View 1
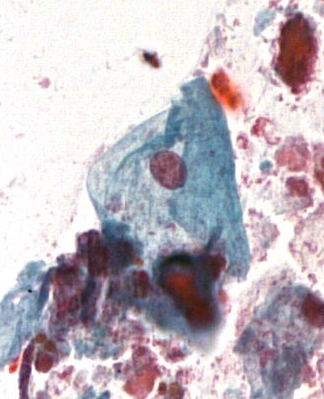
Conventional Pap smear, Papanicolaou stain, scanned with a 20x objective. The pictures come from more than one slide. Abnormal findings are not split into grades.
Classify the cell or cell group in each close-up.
Classified as negative for intraepithelial lesion or malignancy (NILM).
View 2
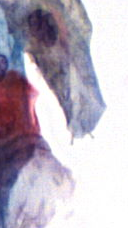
Seen here: not suitable for evaluation.
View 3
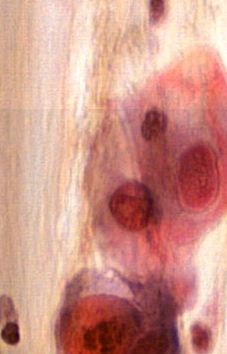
Read as abnormal cells (epithelial cell abnormality).
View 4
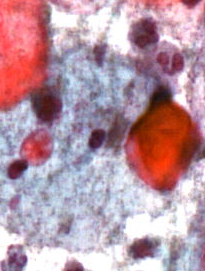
Classified as not suitable for evaluation.
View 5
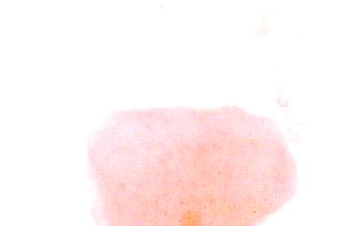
Interpretation: not suitable for evaluation.